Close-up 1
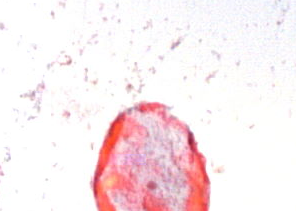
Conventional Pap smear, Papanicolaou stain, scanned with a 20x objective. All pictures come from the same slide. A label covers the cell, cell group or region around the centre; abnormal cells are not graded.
Screening result: not suitable for evaluation
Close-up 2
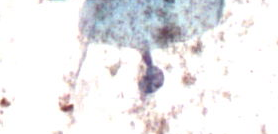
Screening result: not suitable for evaluation
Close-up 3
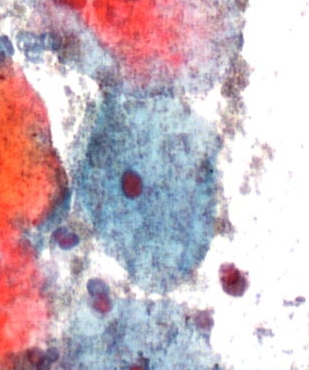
Screening result: normal cells (NILM)
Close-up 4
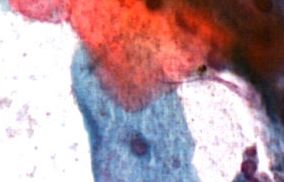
Screening result: not suitable for evaluation
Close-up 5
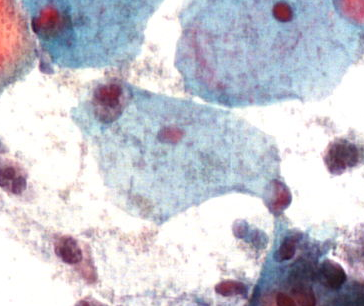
Screening result: normal cells (NILM)
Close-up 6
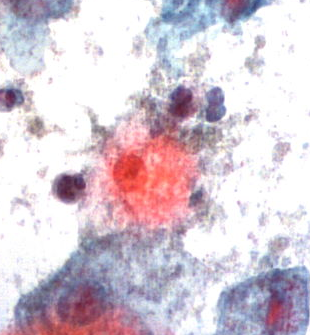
Screening result: normal cells (NILM)